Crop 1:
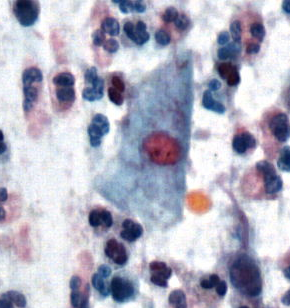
Cervical cytology (conventional smear), Papanicolaou stain.
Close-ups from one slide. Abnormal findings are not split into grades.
Classified as not suitable for evaluation.
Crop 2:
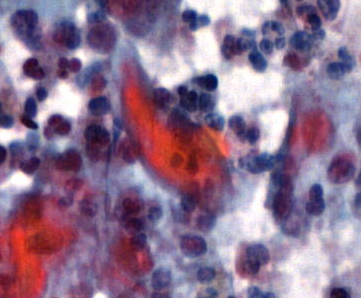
Seen here: not suitable for evaluation.